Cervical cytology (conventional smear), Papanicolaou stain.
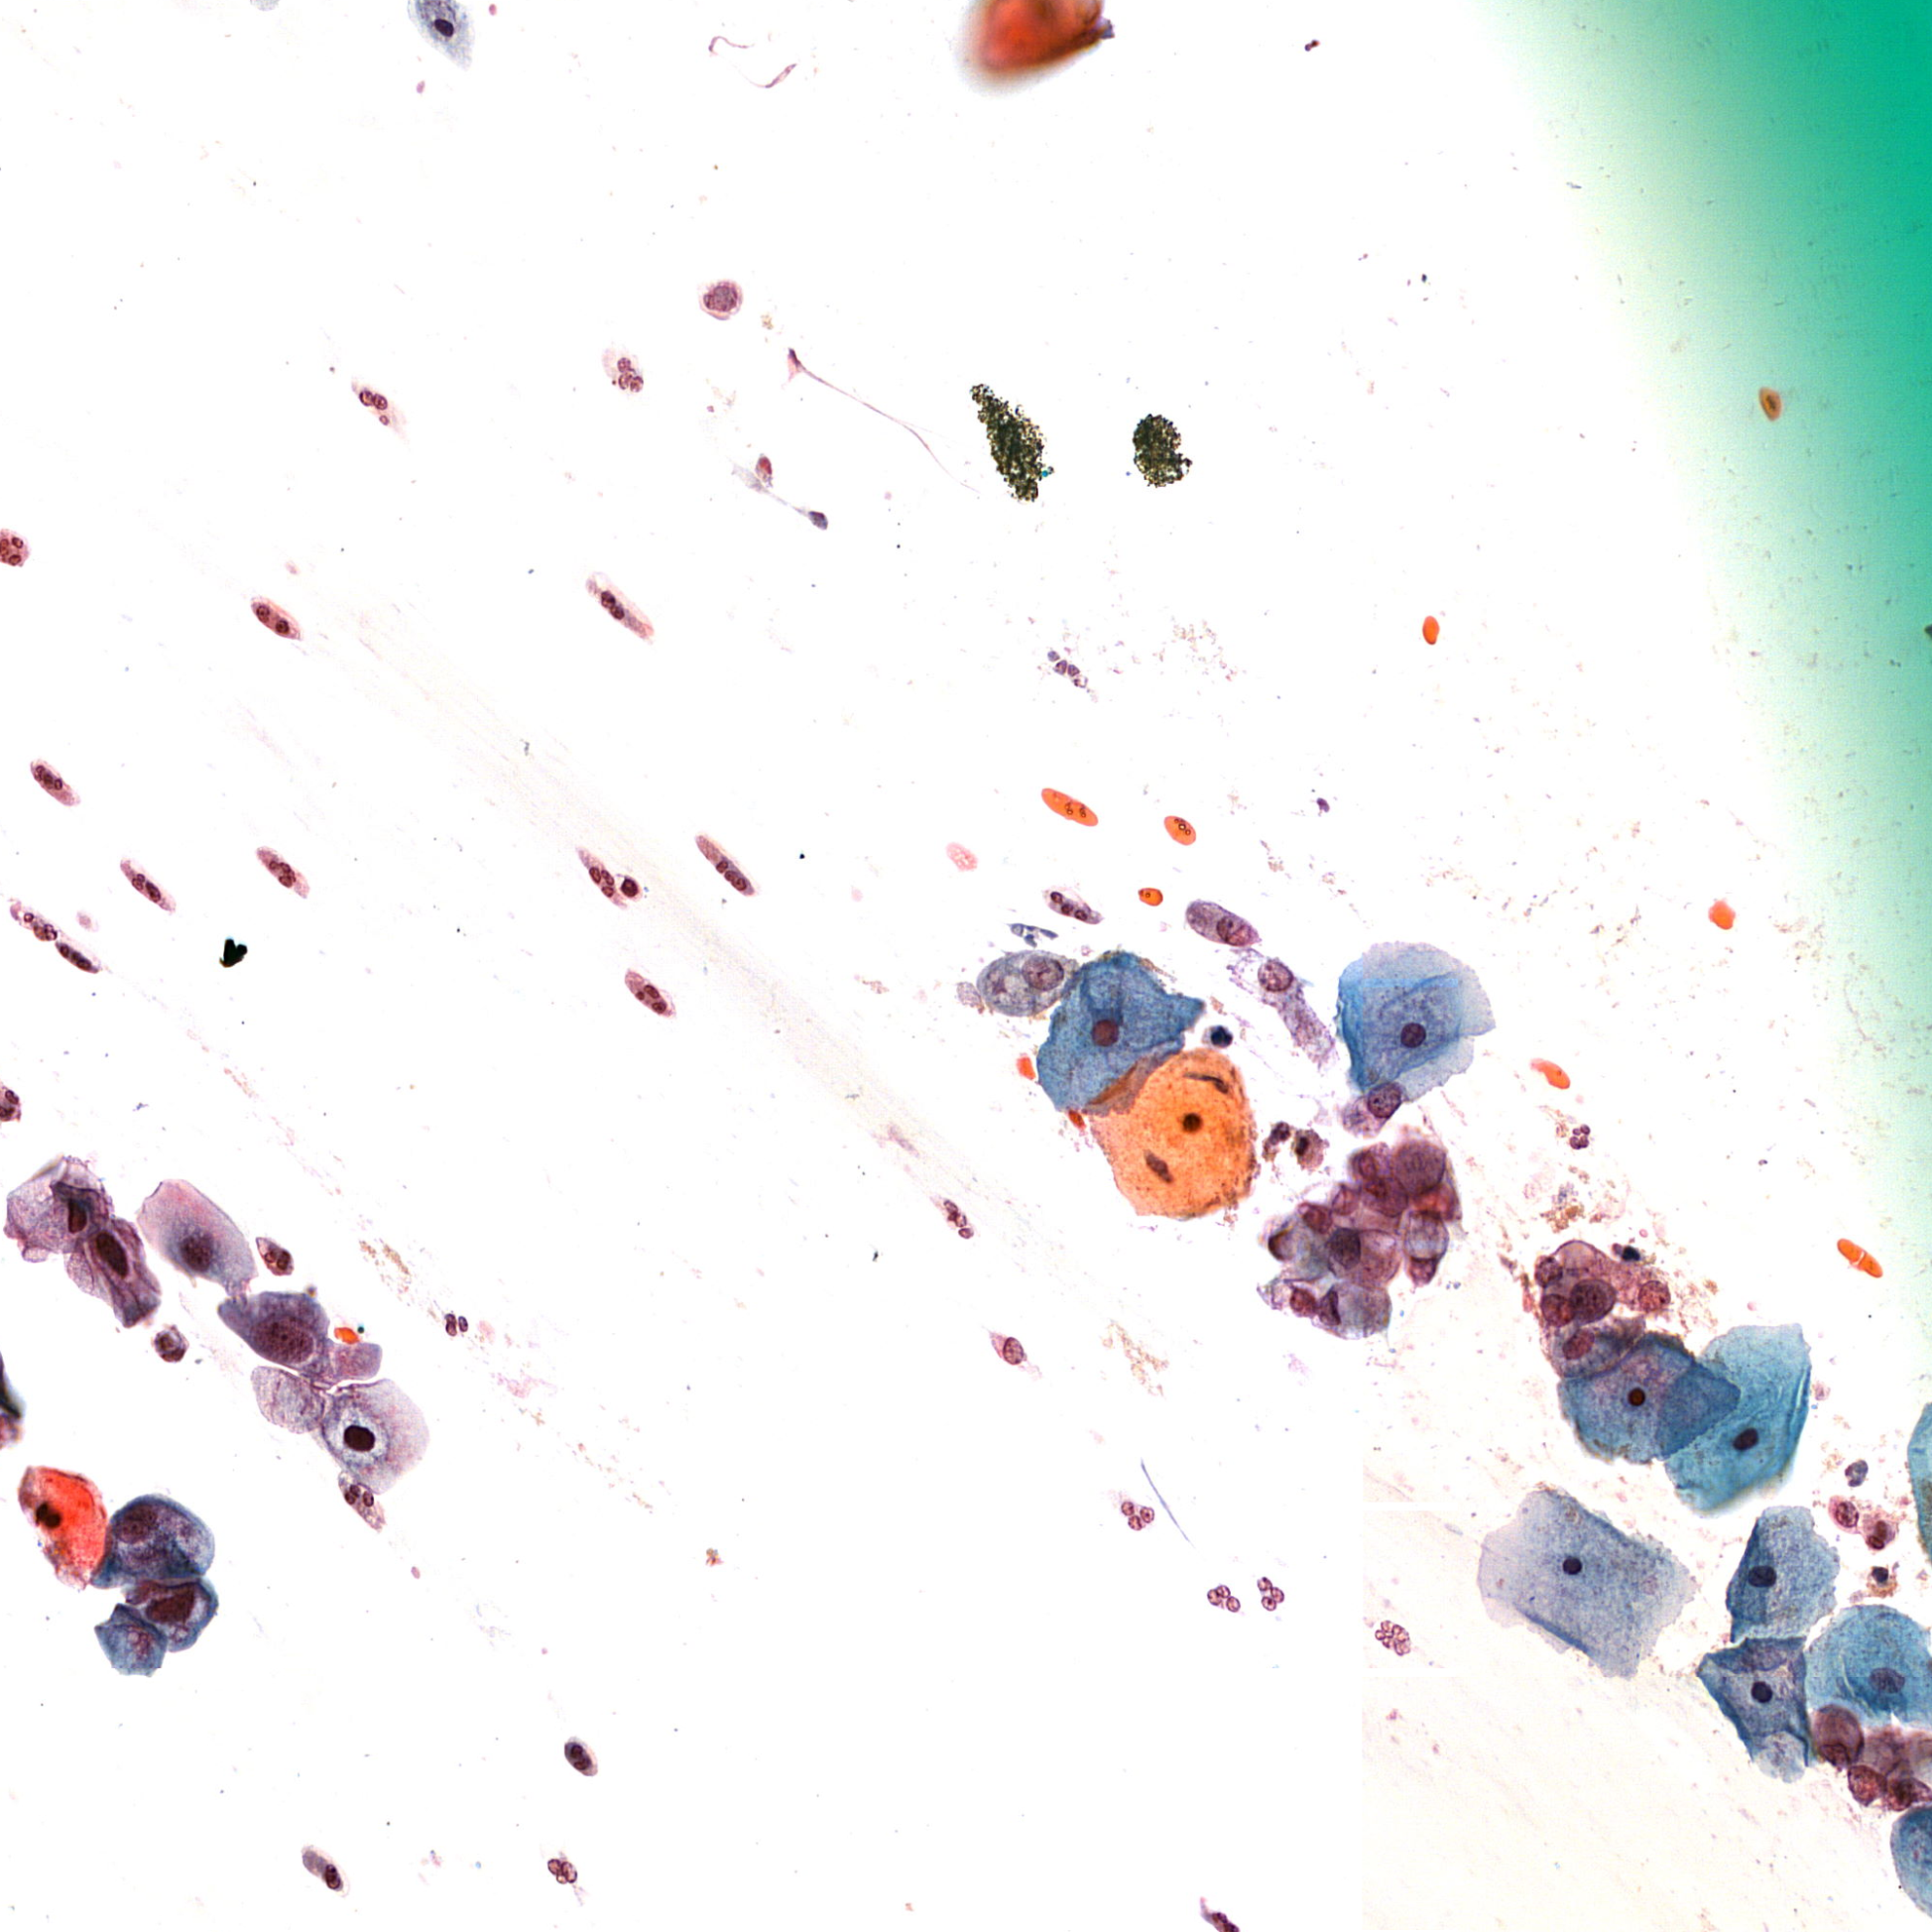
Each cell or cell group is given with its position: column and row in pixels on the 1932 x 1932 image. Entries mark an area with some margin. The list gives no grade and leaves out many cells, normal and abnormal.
1. Normal cells (NILM): column 1402, row 1019
2. Normal cells (NILM): column 1153, row 1090
3. Epithelial cell abnormality: column 165, row 1232
4. Normal cells (NILM): column 1365, row 1237
5. Epithelial cell abnormality: column 343, row 1395
6. Normal cells (NILM): column 1781, row 1575
7. Normal cells (NILM): column 1599, row 1579